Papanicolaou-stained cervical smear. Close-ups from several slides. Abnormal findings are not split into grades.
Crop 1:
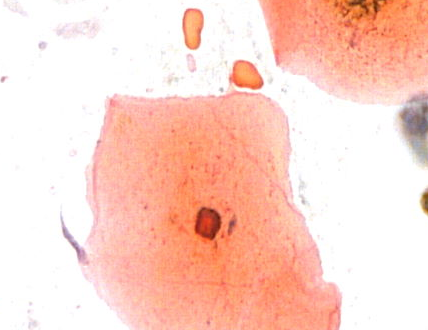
Screening result: negative for intraepithelial lesion or malignancy (NILM)
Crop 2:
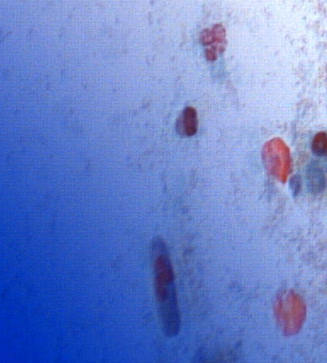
Screening result: not interpretable
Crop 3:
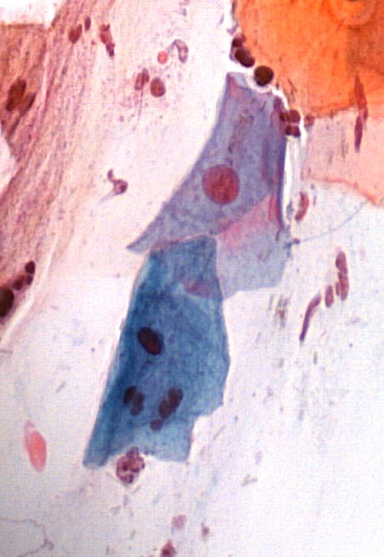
Screening result: negative for intraepithelial lesion or malignancy (NILM)
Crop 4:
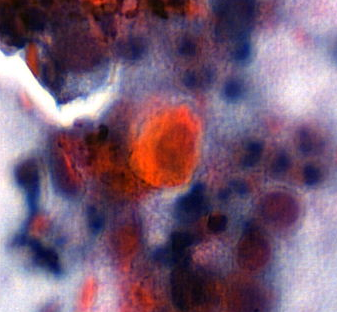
Screening result: epithelial cell abnormality
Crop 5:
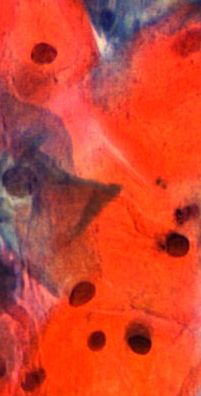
Screening result: negative for intraepithelial lesion or malignancy (NILM)
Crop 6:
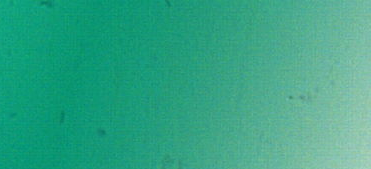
Screening result: not interpretable